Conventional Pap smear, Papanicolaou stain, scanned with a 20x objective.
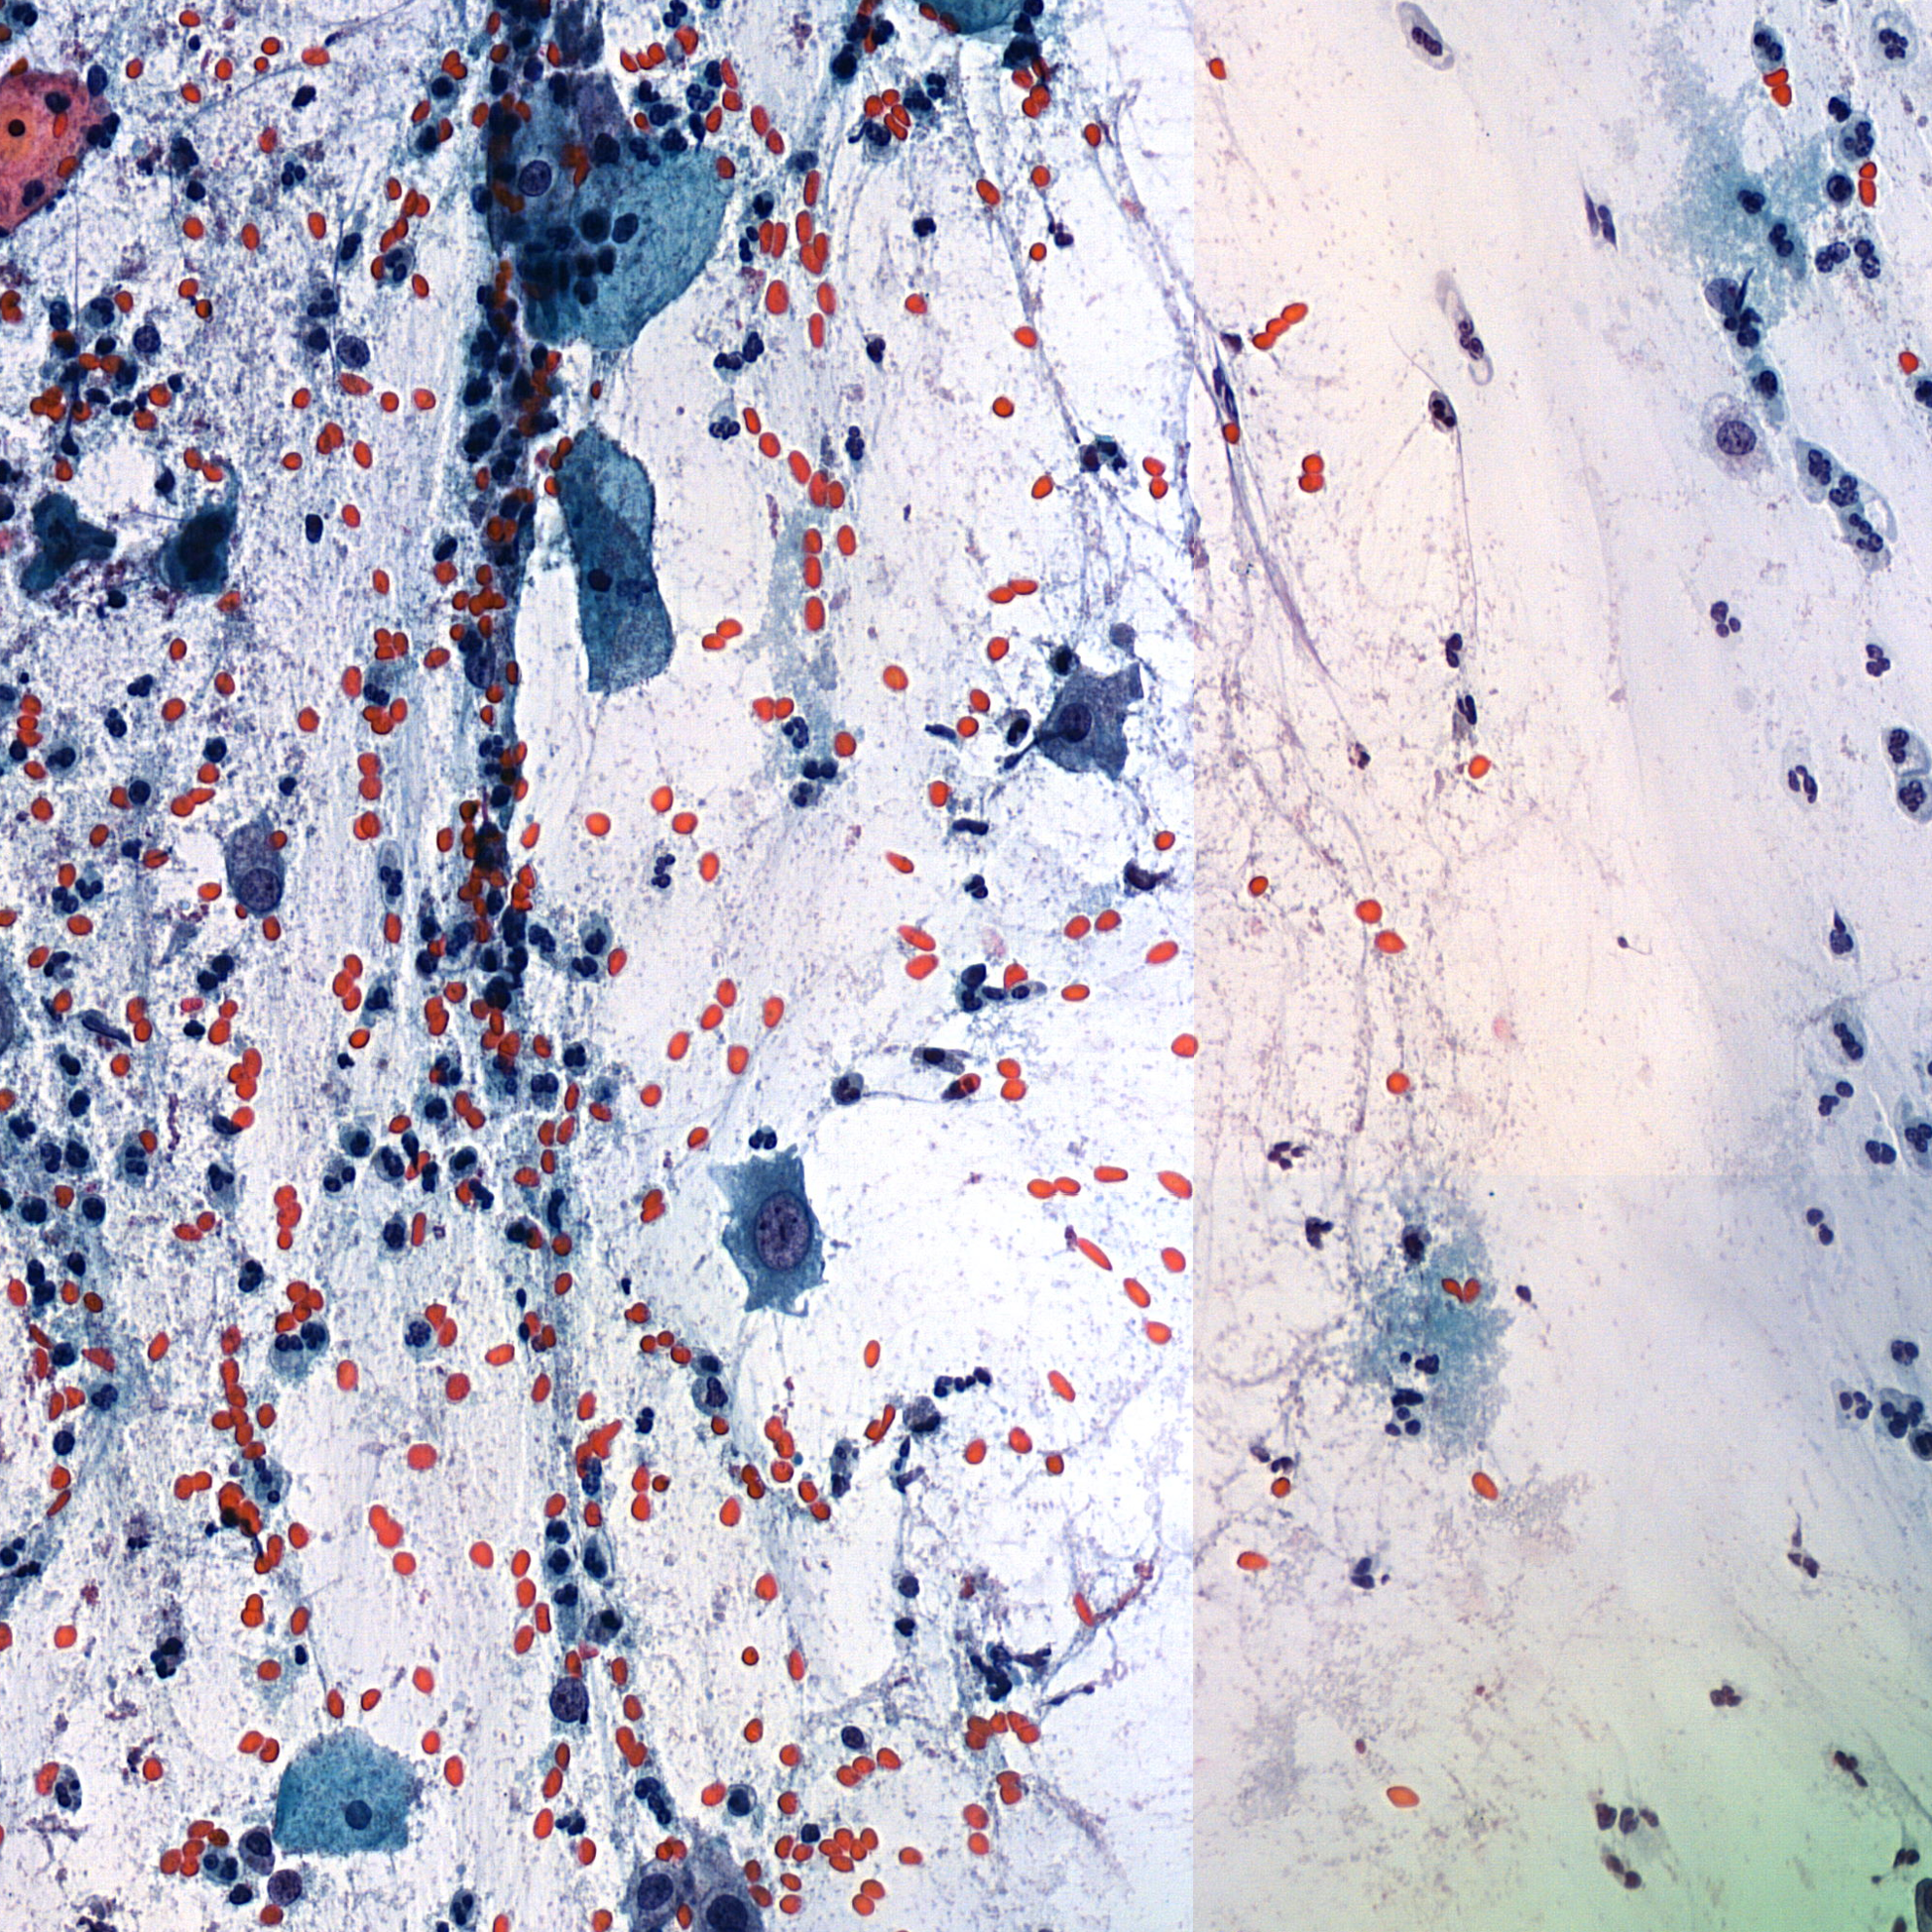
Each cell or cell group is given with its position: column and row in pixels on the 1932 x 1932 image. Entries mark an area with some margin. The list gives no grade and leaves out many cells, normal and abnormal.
- column 1748, row 242: not interpretable
- column 613, row 562: normal cells (NILM)
- column 1090, row 717: abnormal epithelial cells
- column 1217, row 867: not interpretable
- column 8, row 1010: not interpretable
- column 1423, row 1343: not interpretable
- column 9, row 1605: not interpretable
- column 344, row 1810: normal cells (NILM)
- column 695, row 1888: abnormal epithelial cells